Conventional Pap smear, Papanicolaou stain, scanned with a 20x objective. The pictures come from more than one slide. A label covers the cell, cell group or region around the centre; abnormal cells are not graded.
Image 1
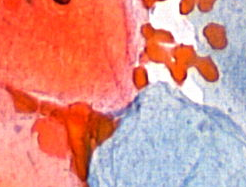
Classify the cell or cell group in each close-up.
Seen here: not suitable for evaluation.
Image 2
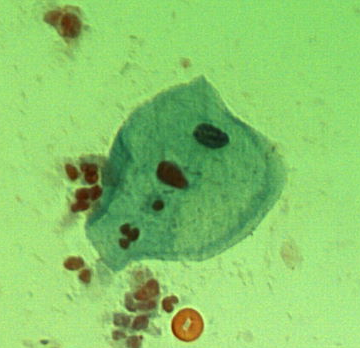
Seen here: no epithelial abnormality (NILM).
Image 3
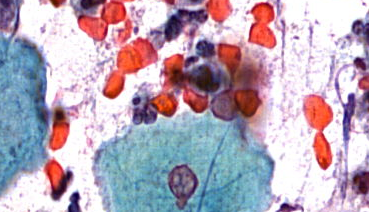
Not suitable for evaluation.
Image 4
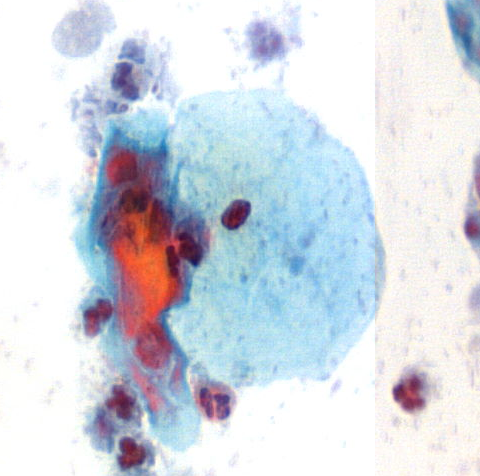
Interpretation: no epithelial abnormality (NILM).